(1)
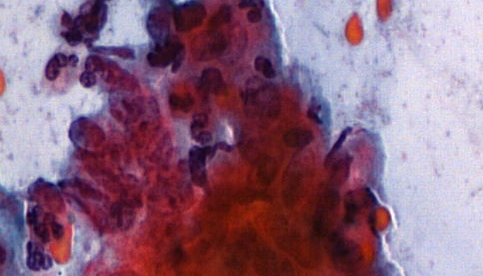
Conventional Pap smear, Papanicolaou stain, scanned with a 20x objective.
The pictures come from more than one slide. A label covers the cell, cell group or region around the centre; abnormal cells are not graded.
Screening result: not interpretable
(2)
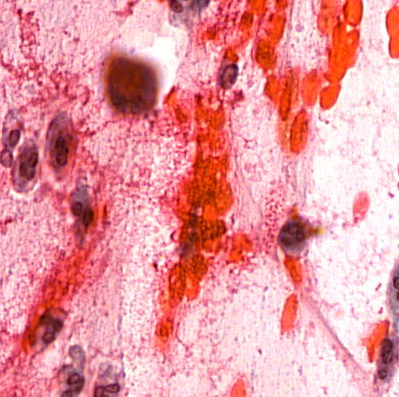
Screening result: not interpretable
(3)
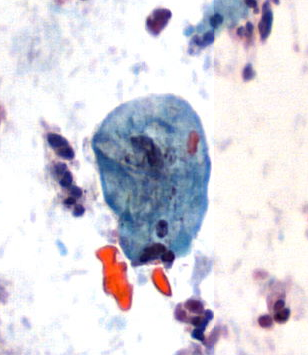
Screening result: negative for intraepithelial lesion or malignancy (NILM)